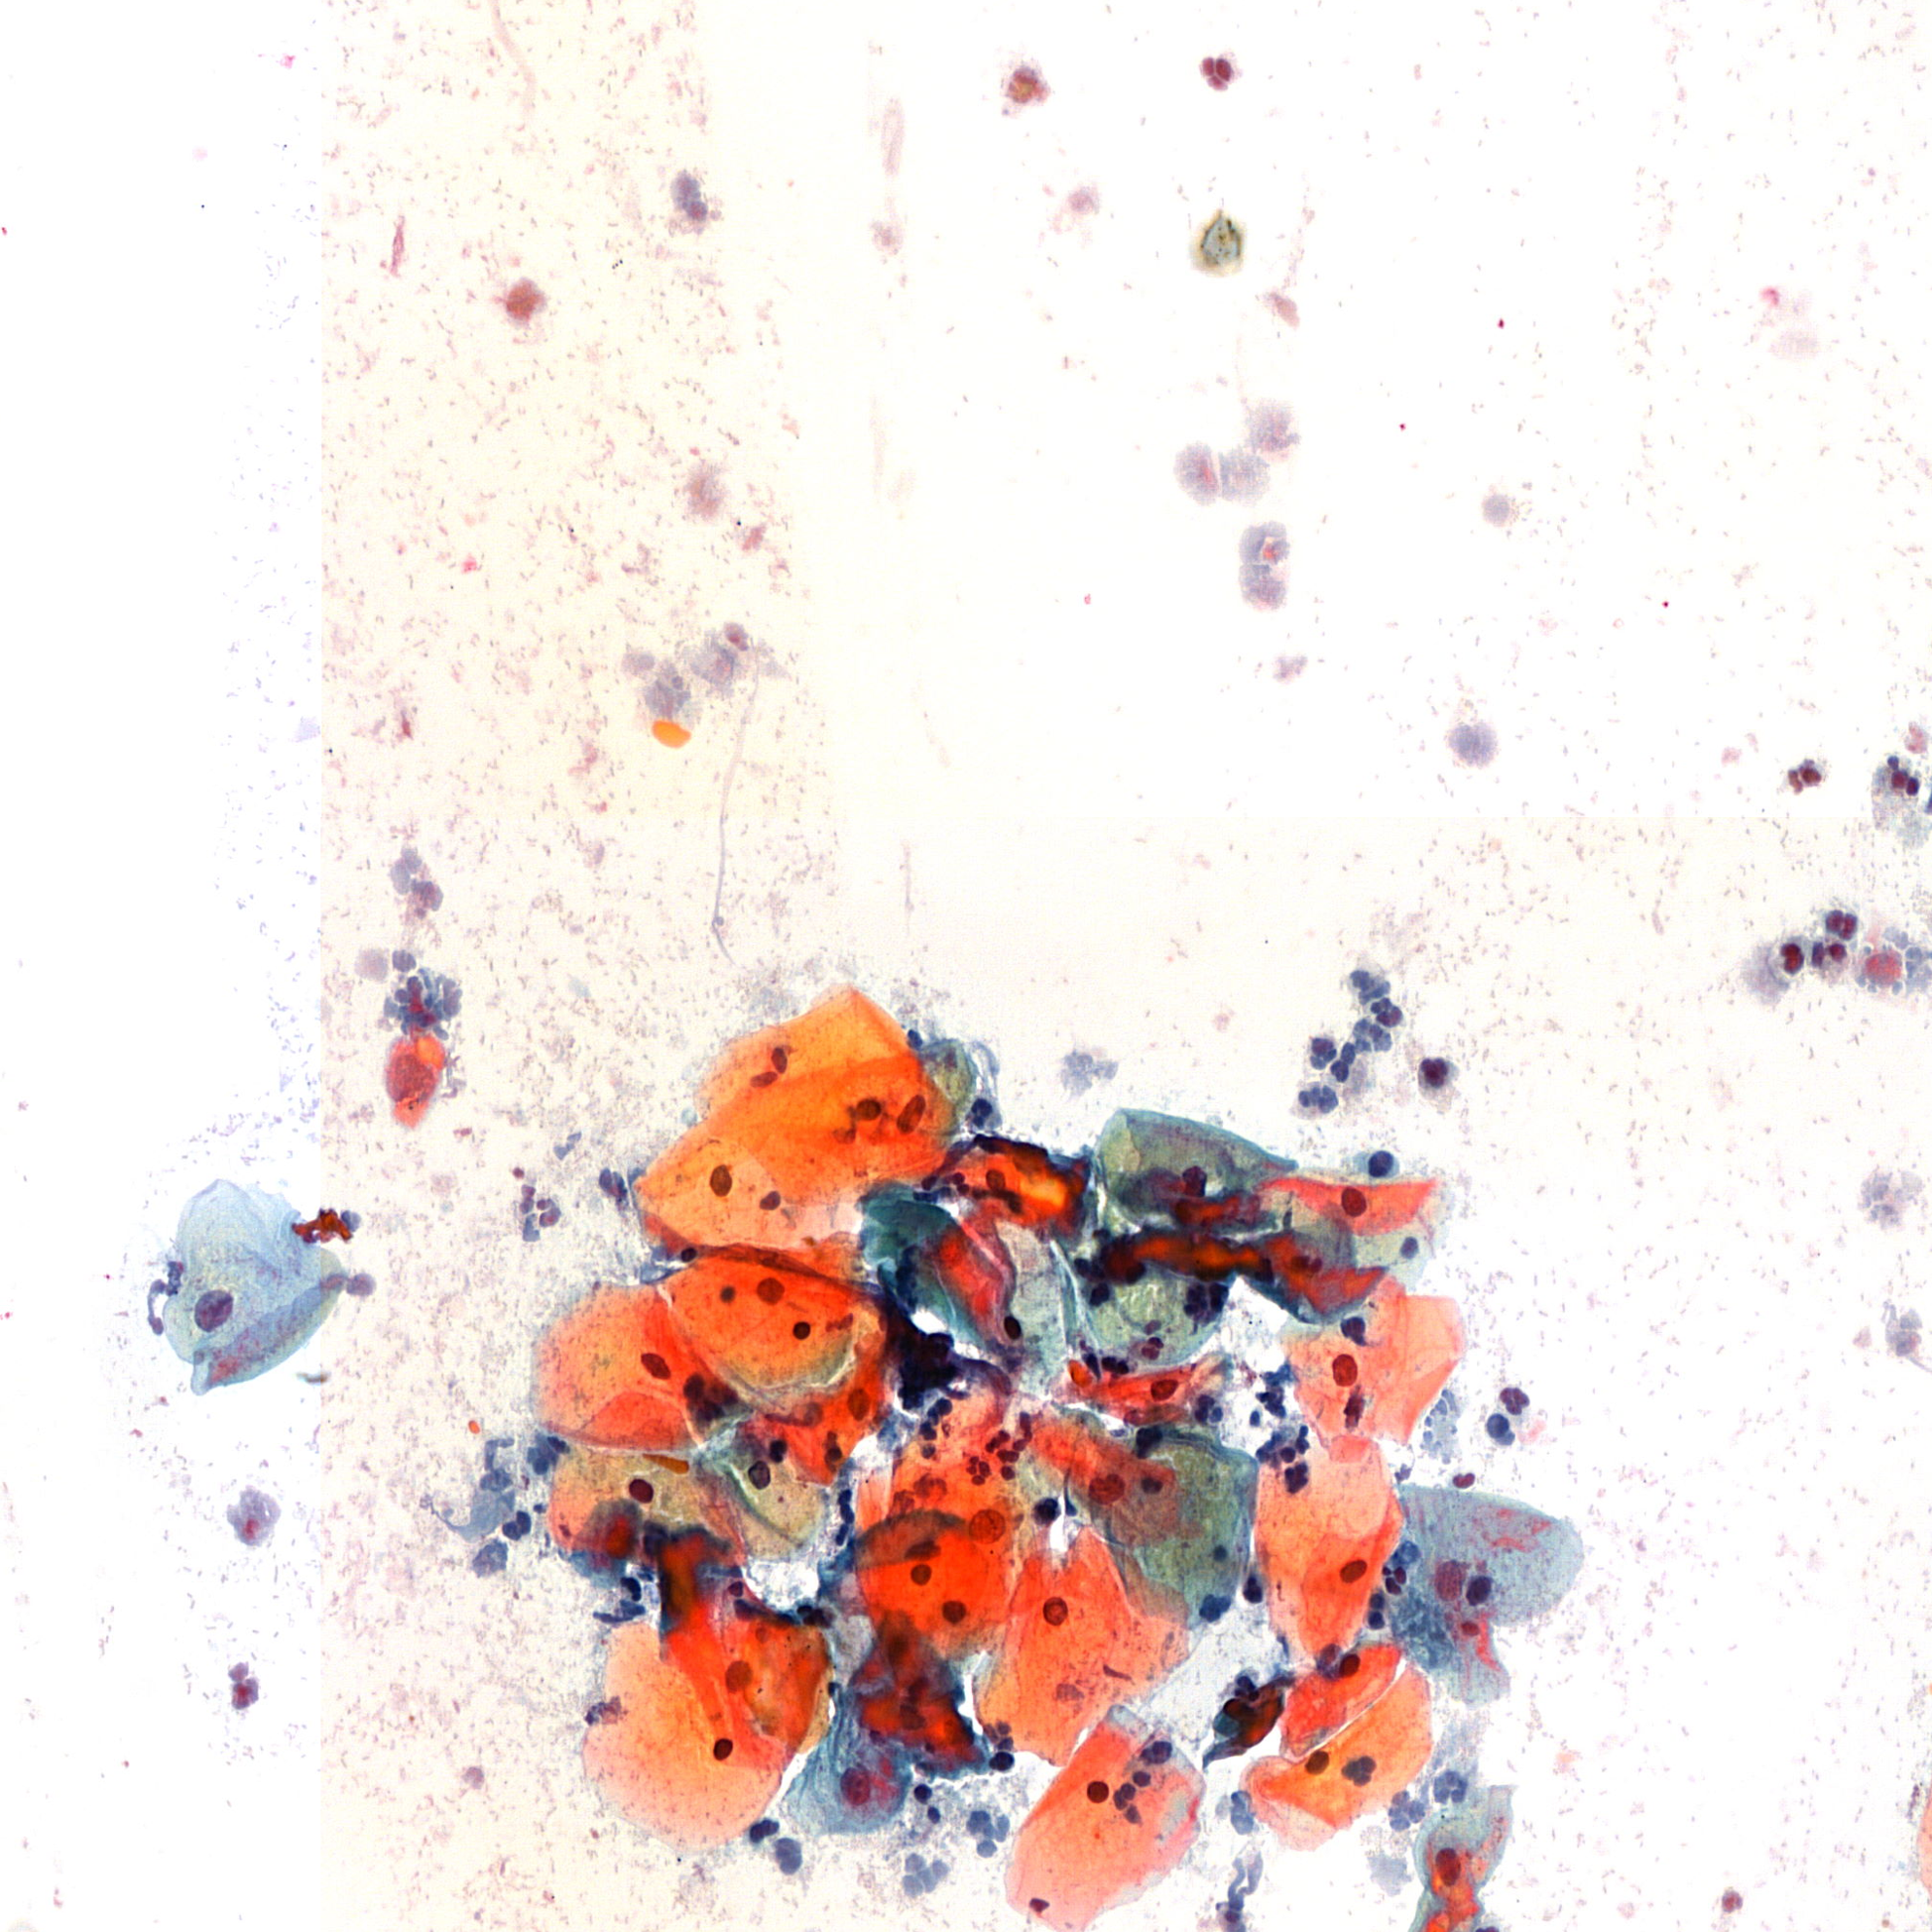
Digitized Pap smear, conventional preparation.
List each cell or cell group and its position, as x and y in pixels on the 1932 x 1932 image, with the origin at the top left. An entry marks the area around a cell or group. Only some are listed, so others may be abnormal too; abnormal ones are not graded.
Normal cells (NILM): x=252, y=1282; x=1171, y=1522; x=1481, y=1589